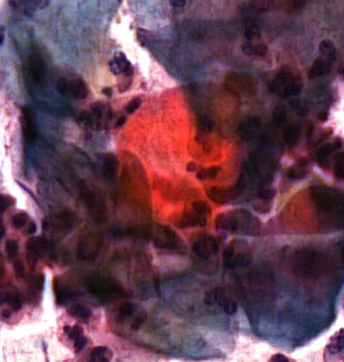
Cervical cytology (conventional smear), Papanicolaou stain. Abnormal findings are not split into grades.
Not interpretable.